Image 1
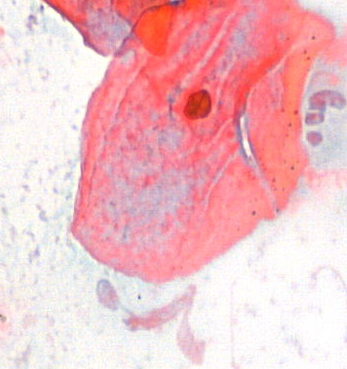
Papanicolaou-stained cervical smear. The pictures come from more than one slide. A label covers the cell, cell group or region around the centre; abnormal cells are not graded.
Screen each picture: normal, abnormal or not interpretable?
Interpretation: normal, NILM.
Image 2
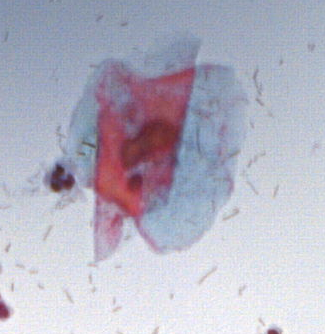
Read as normal, NILM.
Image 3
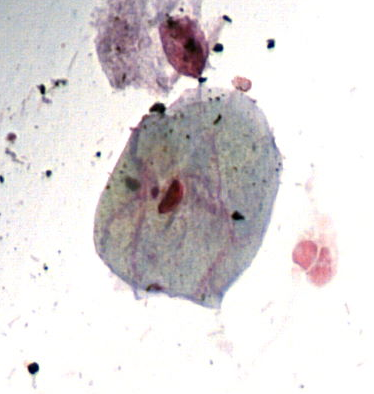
Read as normal, NILM.
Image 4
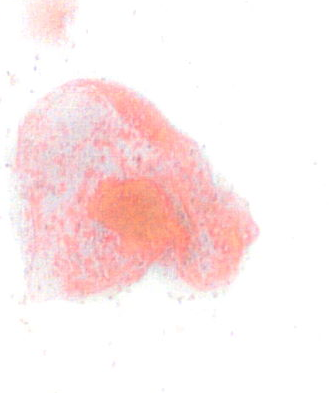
Unsuitable for assessment.
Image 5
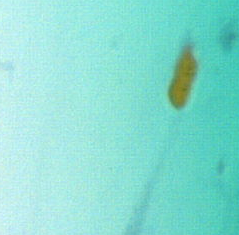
Interpretation: unsuitable for assessment.